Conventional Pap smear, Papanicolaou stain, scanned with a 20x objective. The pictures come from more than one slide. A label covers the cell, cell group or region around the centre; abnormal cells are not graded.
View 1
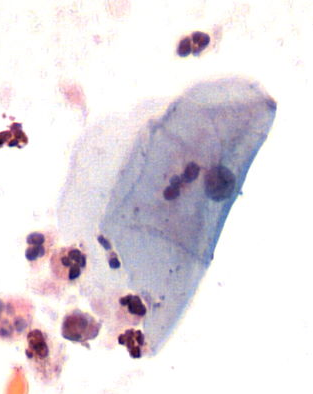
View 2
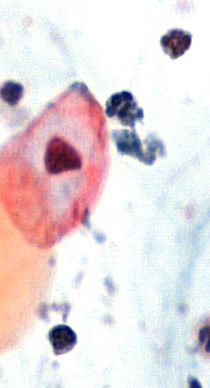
View 1: no epithelial abnormality (NILM)
View 2: epithelial cell abnormality